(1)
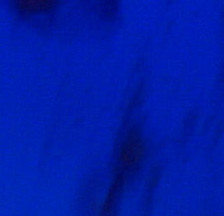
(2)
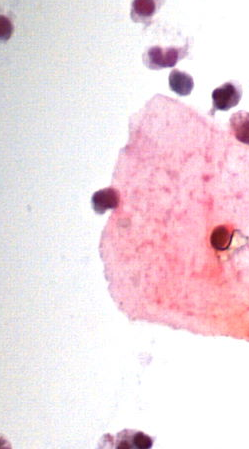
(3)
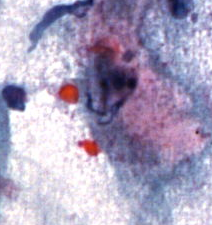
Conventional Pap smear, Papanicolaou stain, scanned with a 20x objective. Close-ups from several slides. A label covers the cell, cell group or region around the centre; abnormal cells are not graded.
Image 1: not interpretable
Image 2: normal cells (NILM)
Image 3: epithelial cell abnormality